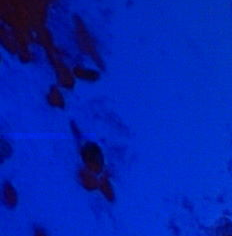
Cervical cytology (conventional smear), Papanicolaou stain.
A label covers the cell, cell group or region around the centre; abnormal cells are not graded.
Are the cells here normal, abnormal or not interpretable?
Seen here: not interpretable.